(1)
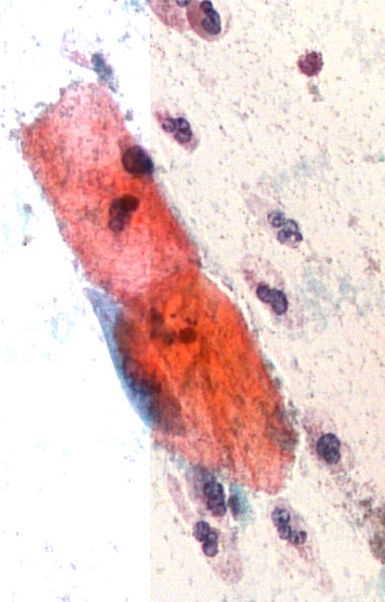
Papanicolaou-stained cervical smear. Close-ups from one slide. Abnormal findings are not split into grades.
Screening result: negative for intraepithelial lesion or malignancy (NILM)
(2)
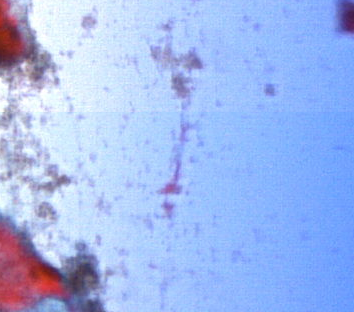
Screening result: not suitable for evaluation
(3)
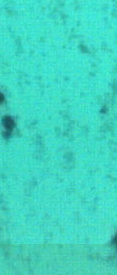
Screening result: not suitable for evaluation